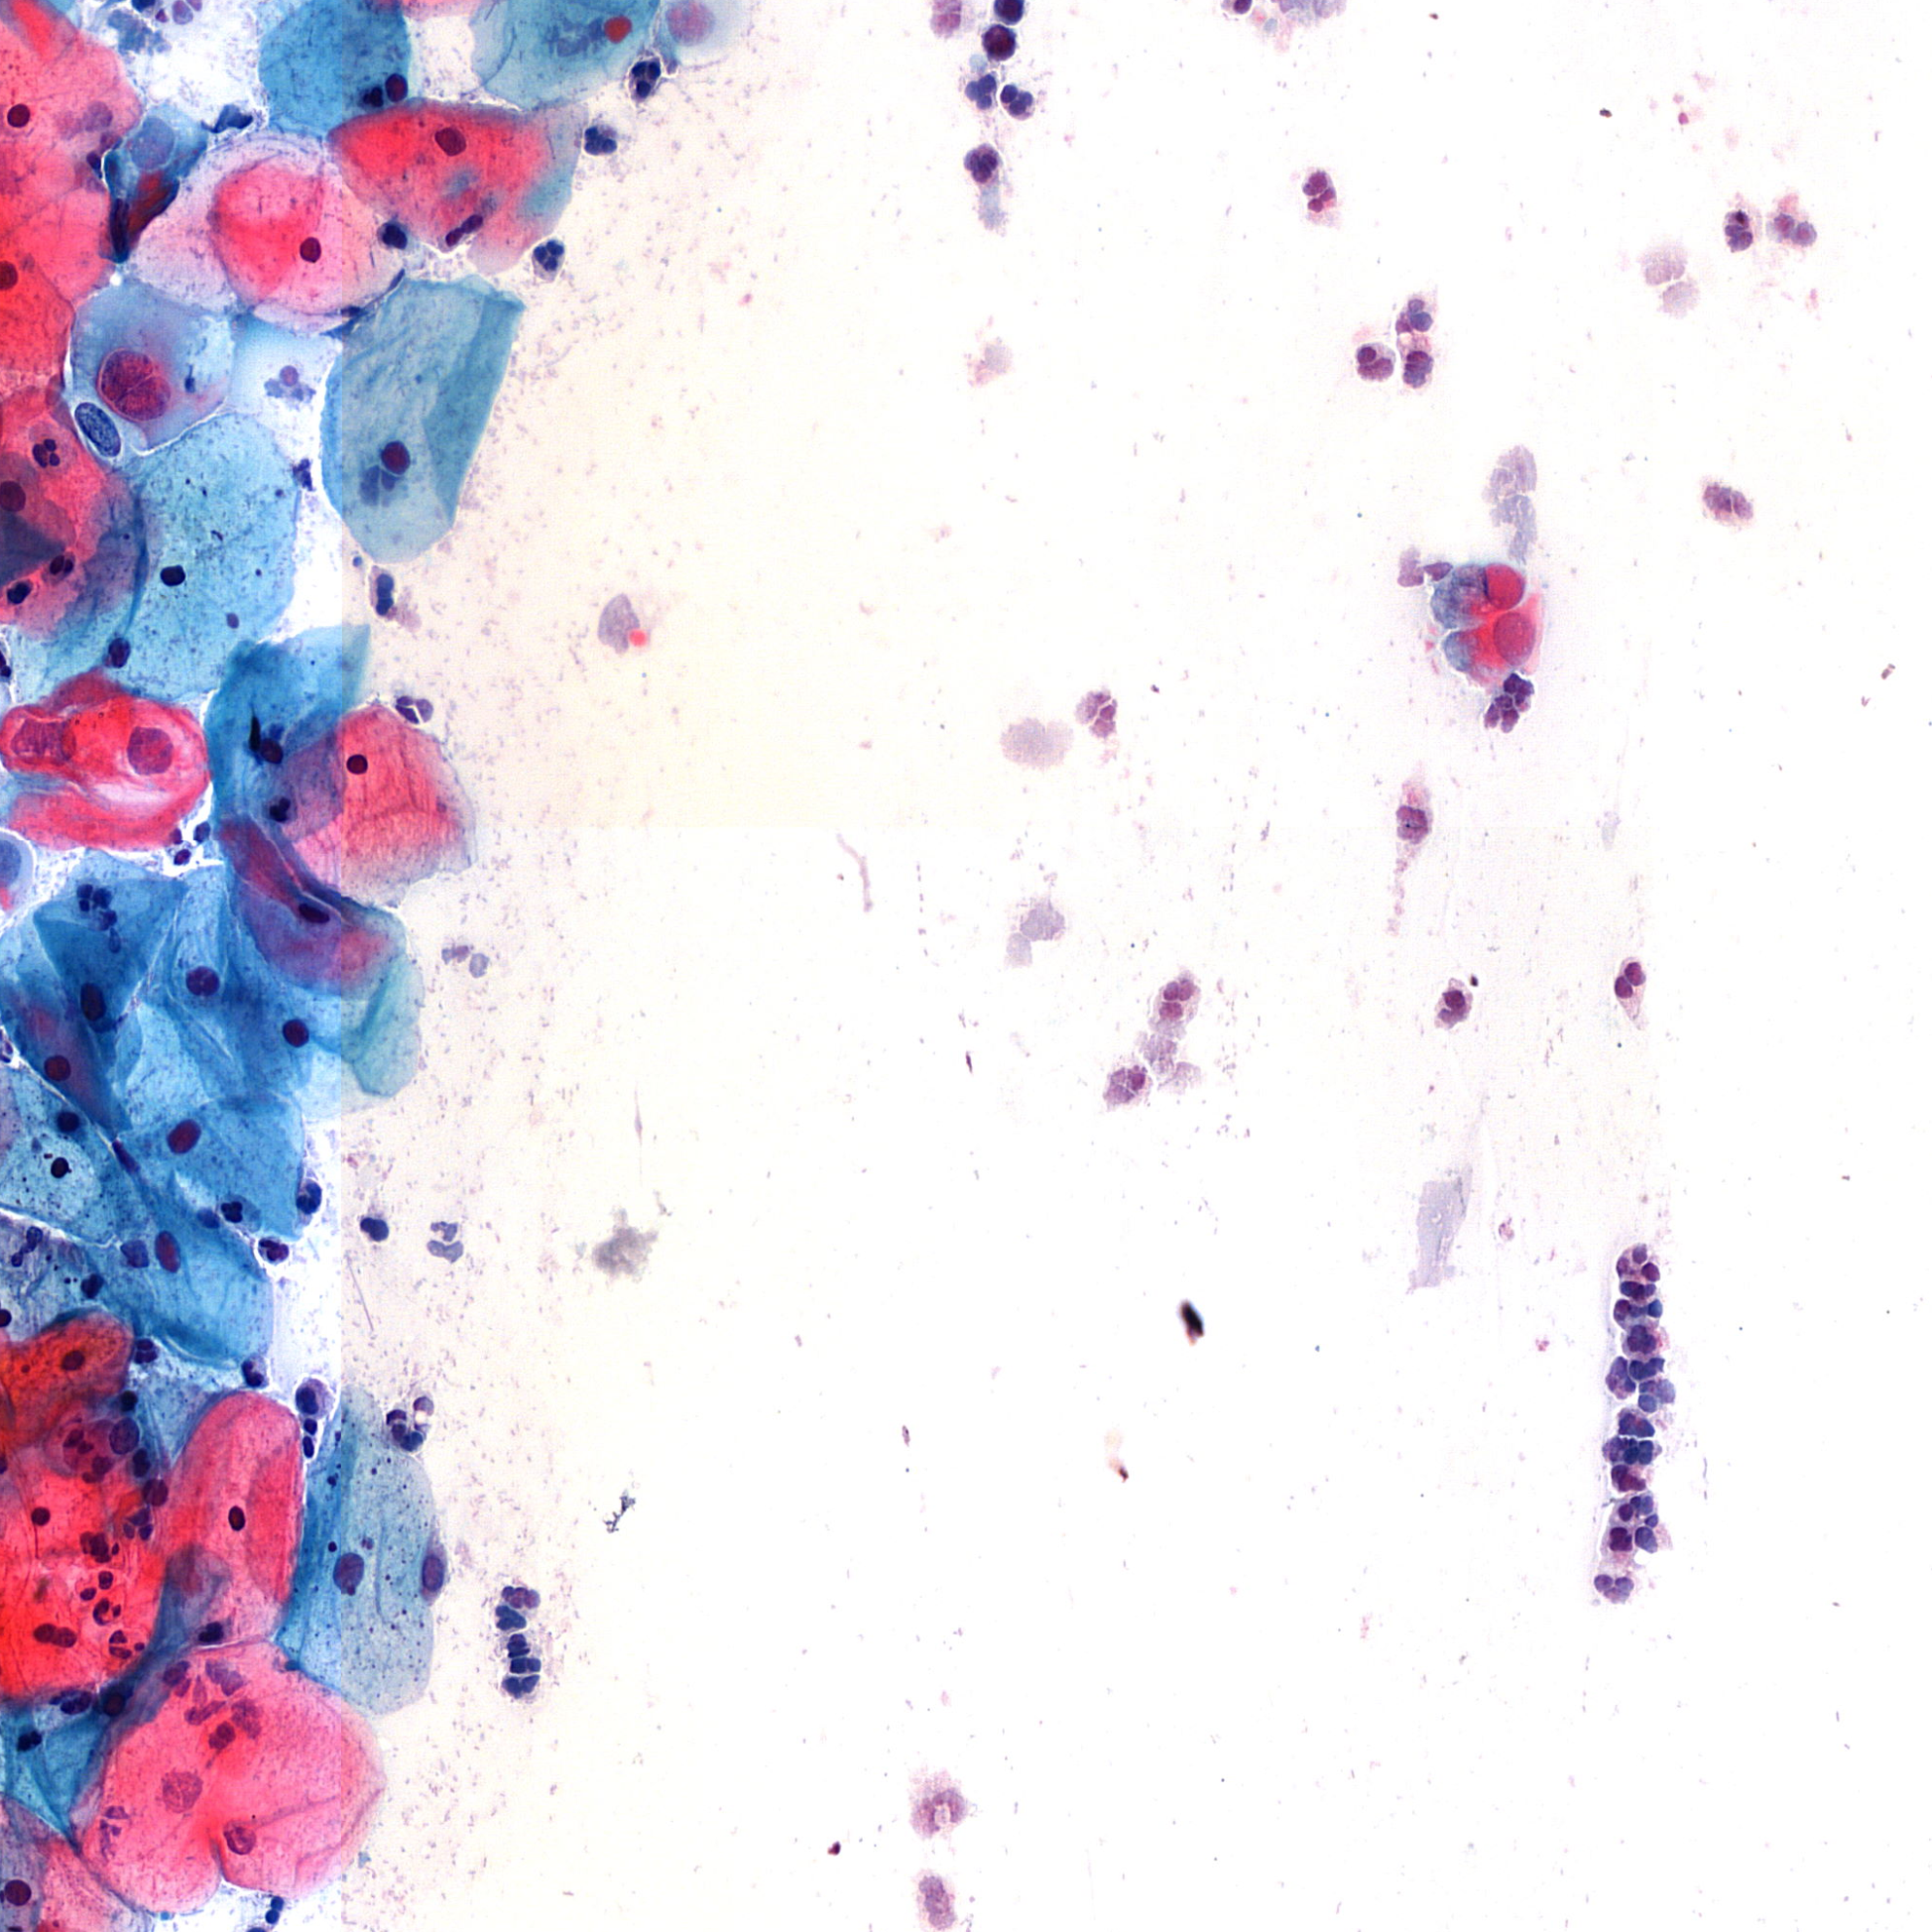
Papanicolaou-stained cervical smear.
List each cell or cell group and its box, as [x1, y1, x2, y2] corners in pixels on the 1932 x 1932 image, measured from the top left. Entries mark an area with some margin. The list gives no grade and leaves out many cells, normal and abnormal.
1. Abnormal epithelial cells: [55, 199, 292, 445]
2. Normal cells (NILM): [0, 993, 199, 1317]